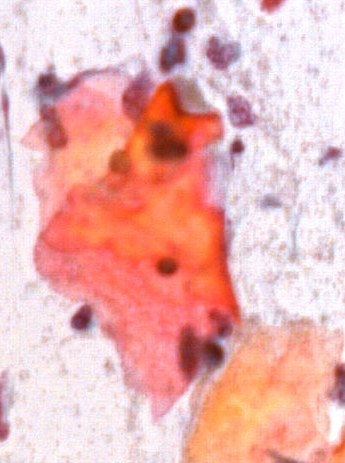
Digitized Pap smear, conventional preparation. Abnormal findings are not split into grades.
No epithelial abnormality (NILM).